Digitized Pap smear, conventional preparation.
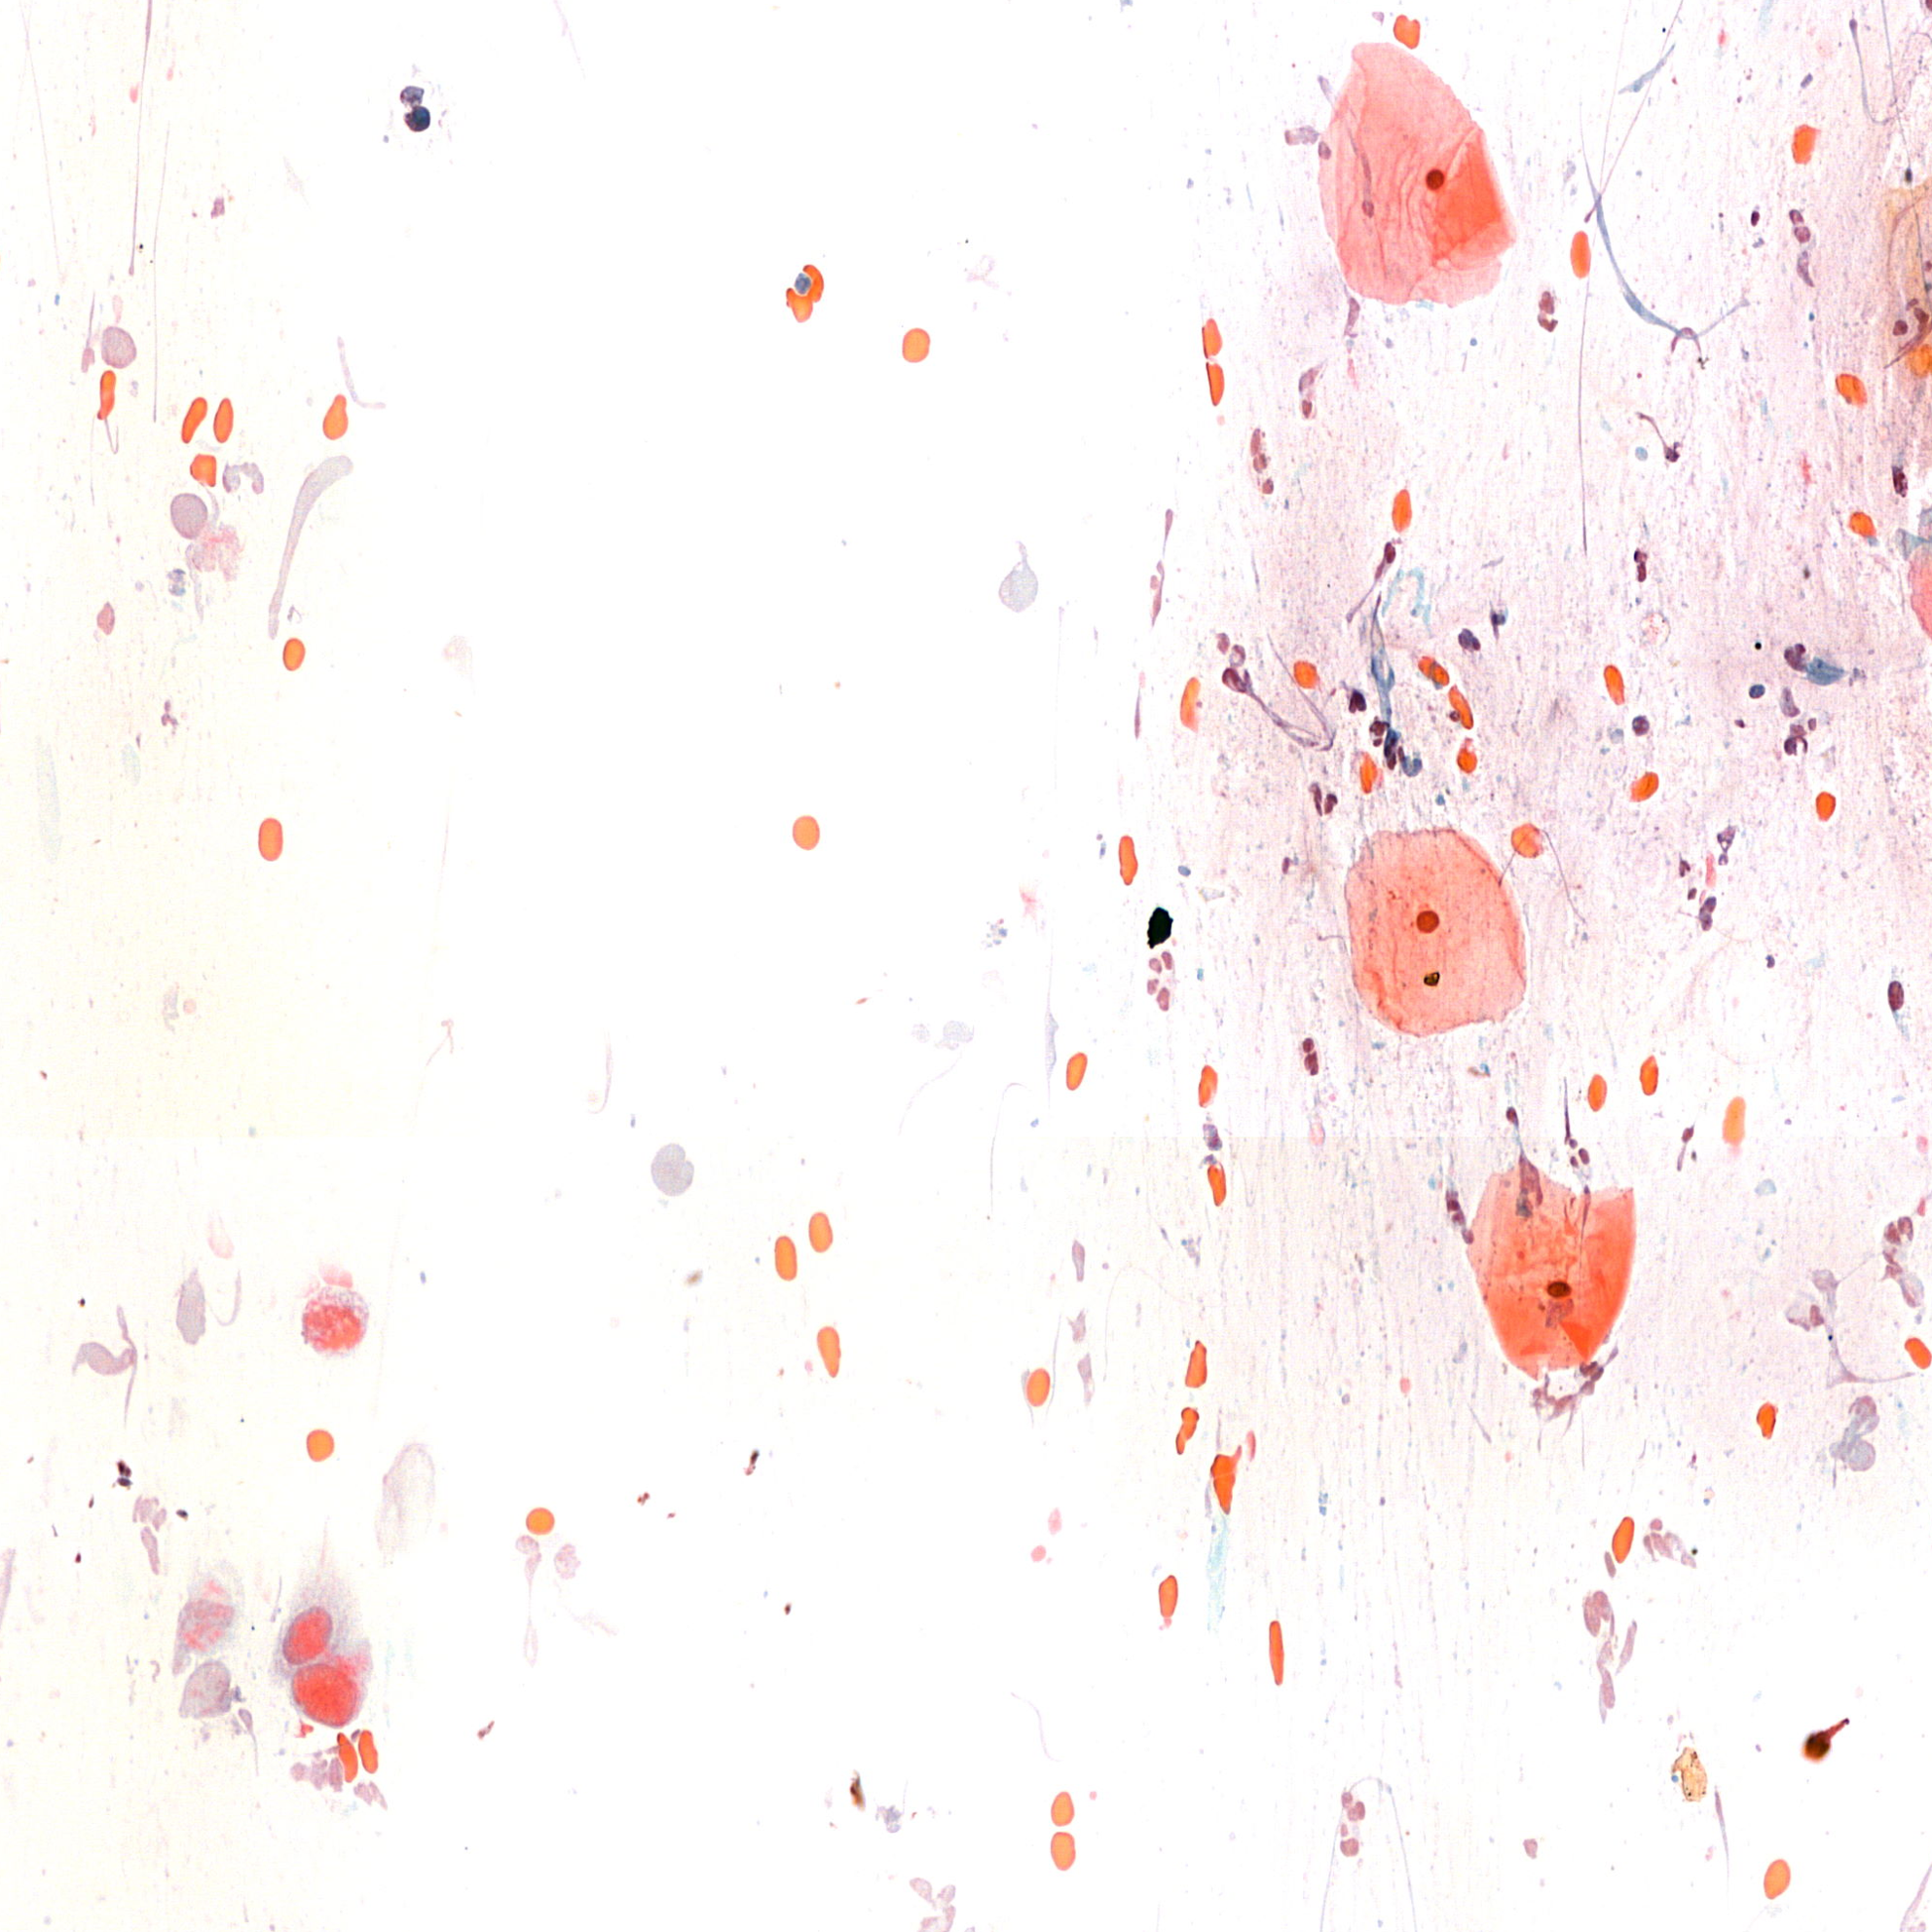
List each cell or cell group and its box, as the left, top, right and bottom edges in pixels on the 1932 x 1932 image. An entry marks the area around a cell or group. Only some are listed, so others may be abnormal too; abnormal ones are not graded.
1. Abnormal epithelial cells: left=185, top=1457, right=460, bottom=1813